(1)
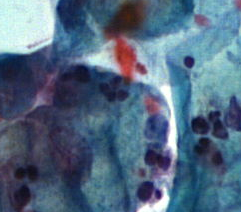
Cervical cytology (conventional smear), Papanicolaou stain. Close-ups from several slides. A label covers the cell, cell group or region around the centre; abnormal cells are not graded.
Screening result: unsuitable for assessment
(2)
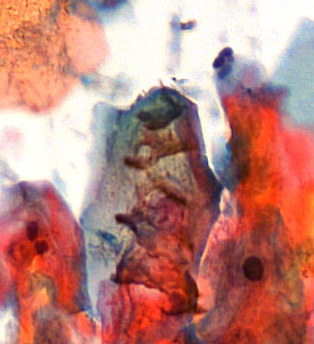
Screening result: unsuitable for assessment
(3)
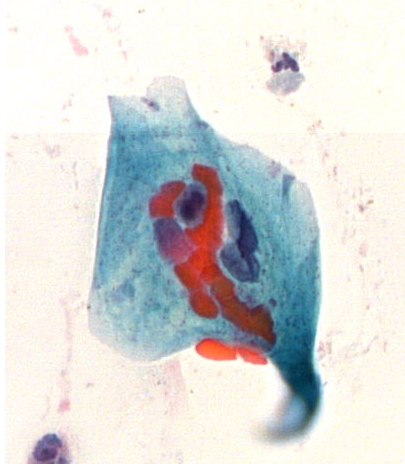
Screening result: abnormal epithelial cells
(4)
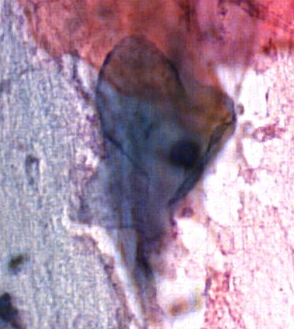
Screening result: unsuitable for assessment
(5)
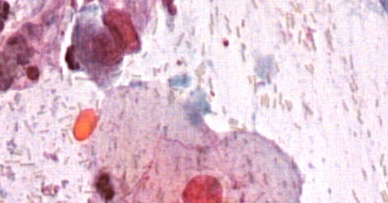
Screening result: unsuitable for assessment
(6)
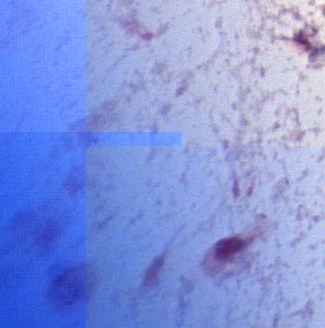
Screening result: unsuitable for assessment